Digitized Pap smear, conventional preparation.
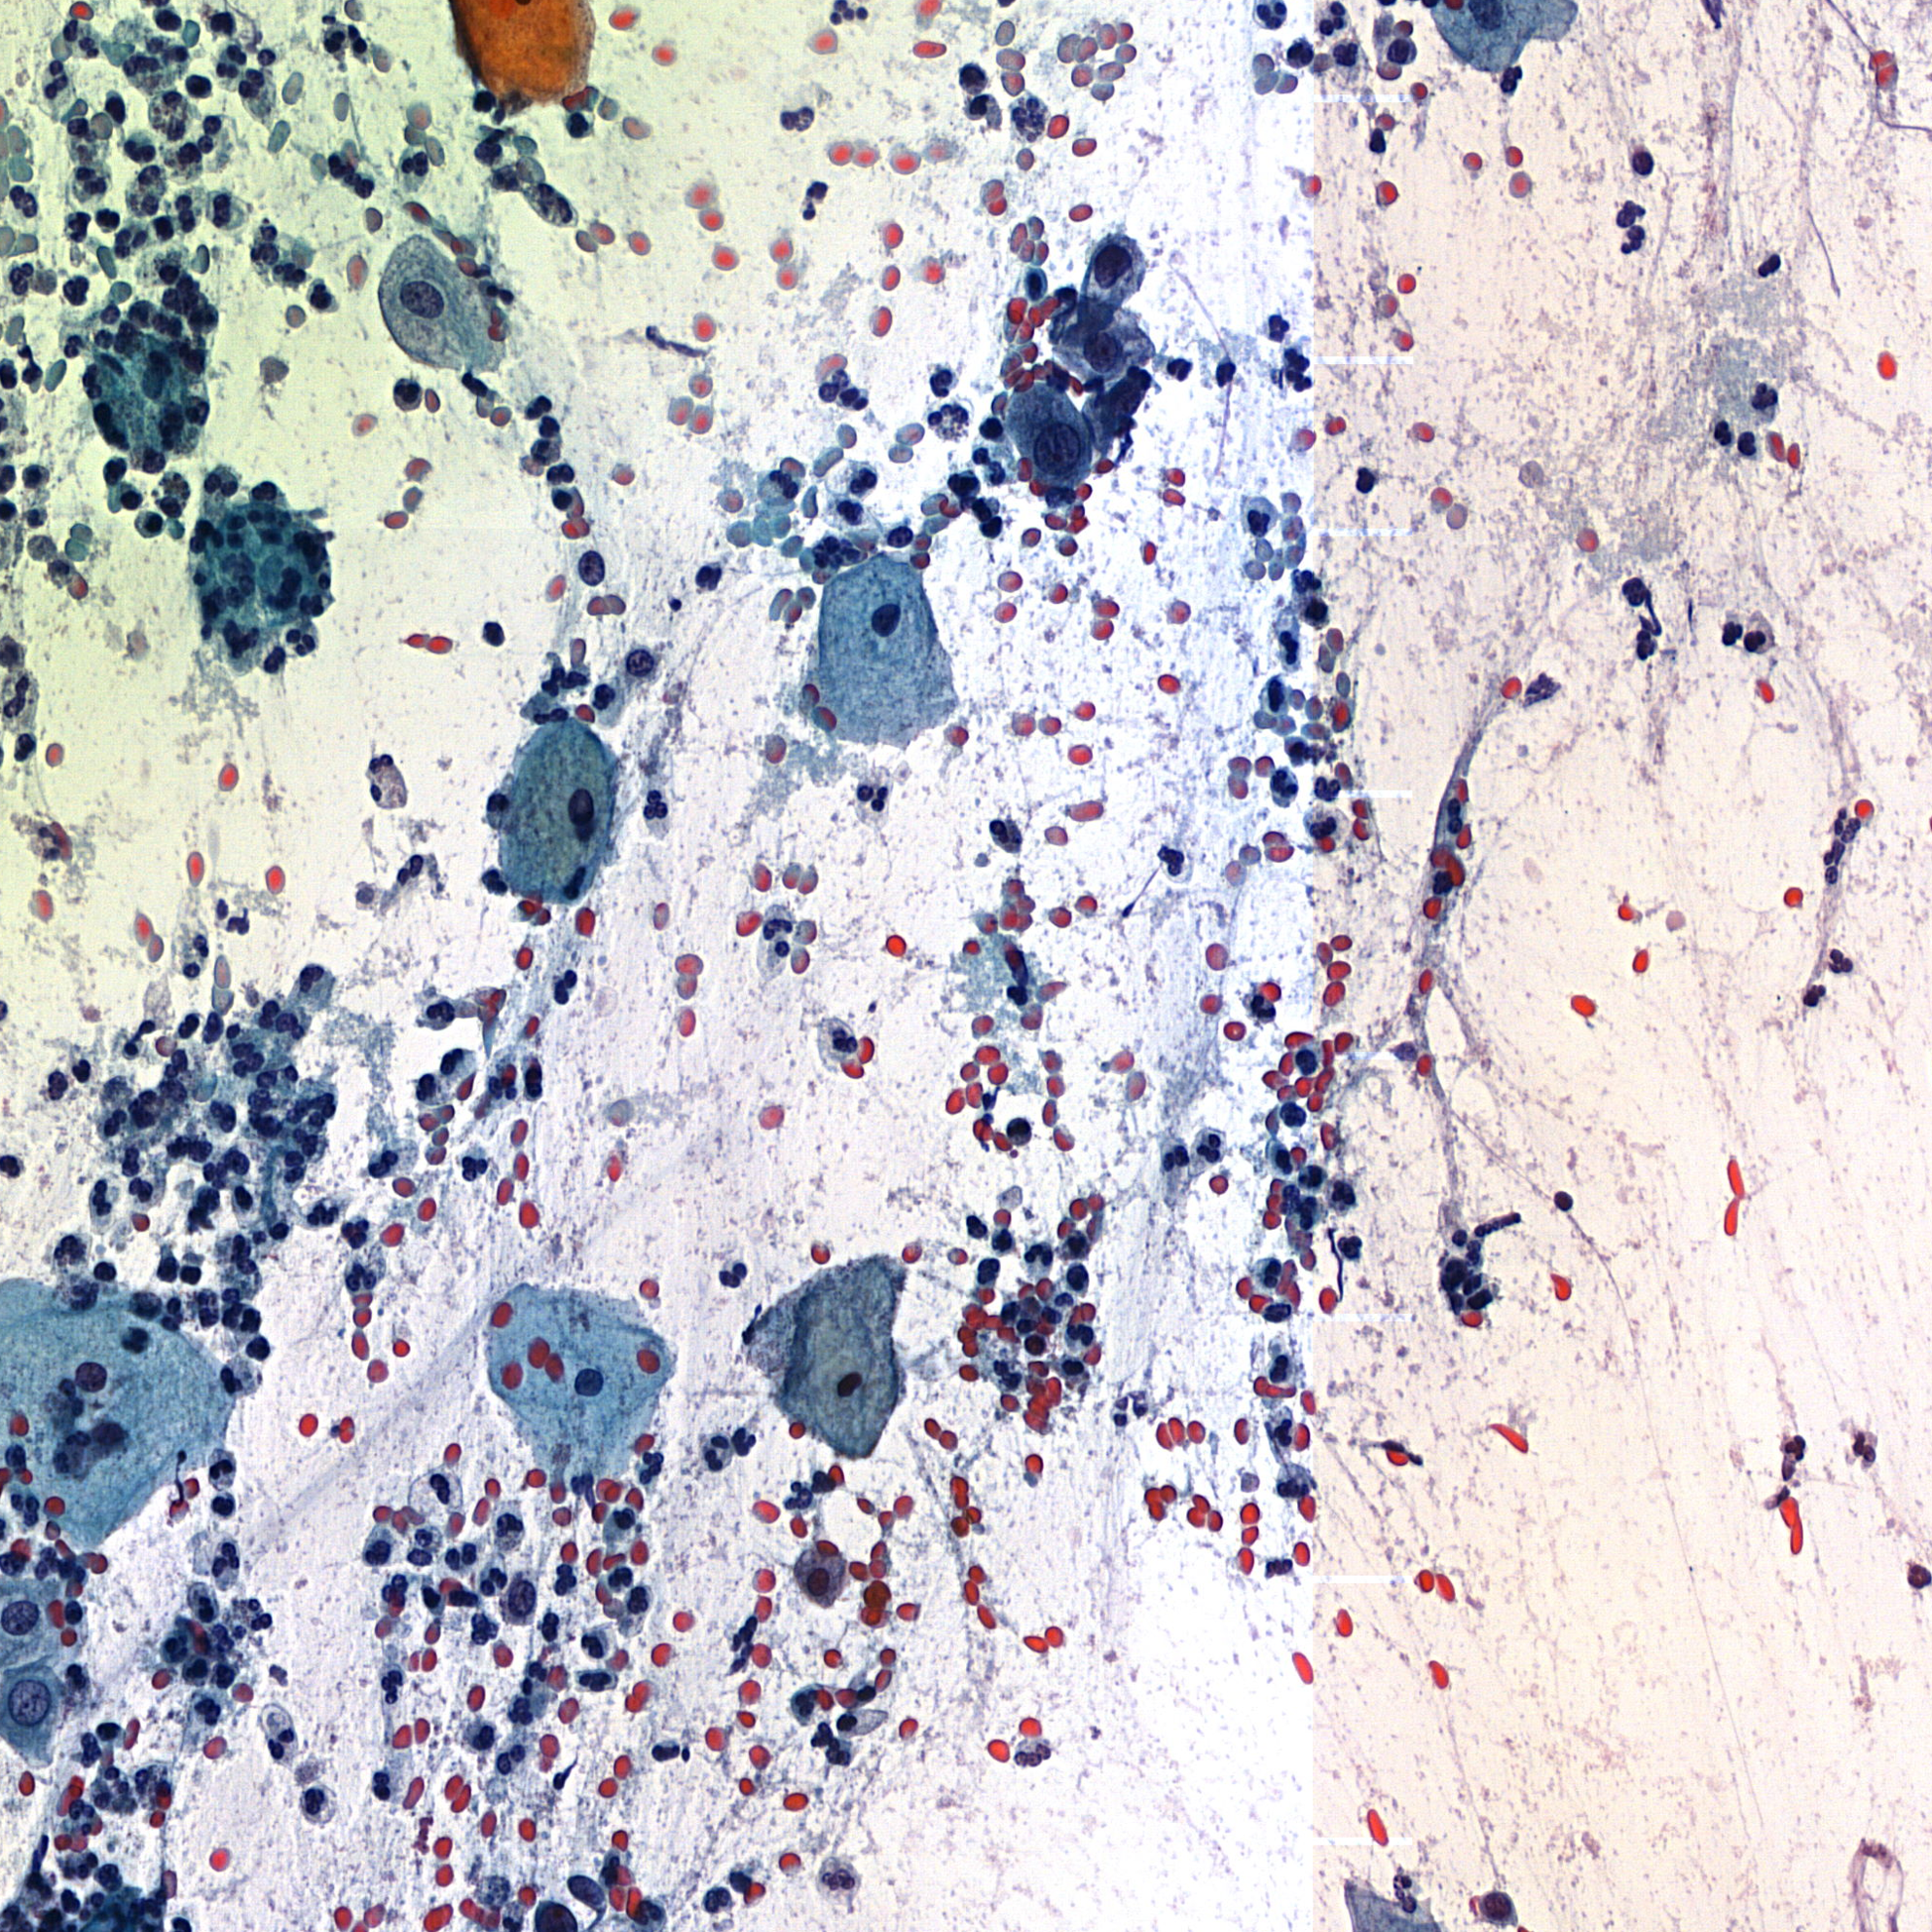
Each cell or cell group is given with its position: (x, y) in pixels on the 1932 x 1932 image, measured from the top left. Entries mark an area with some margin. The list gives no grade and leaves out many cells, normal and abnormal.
Not interpretable at (1502, 31)
Not interpretable at (12, 156)
Normal cells (NILM) at (874, 638)
Normal cells (NILM) at (557, 805)
Normal cells (NILM) at (829, 1357)
Normal cells (NILM) at (572, 1390)
Normal cells (NILM) at (167, 1400)
Not interpretable at (1384, 1612)
Abnormal epithelial cells at (35, 1672)